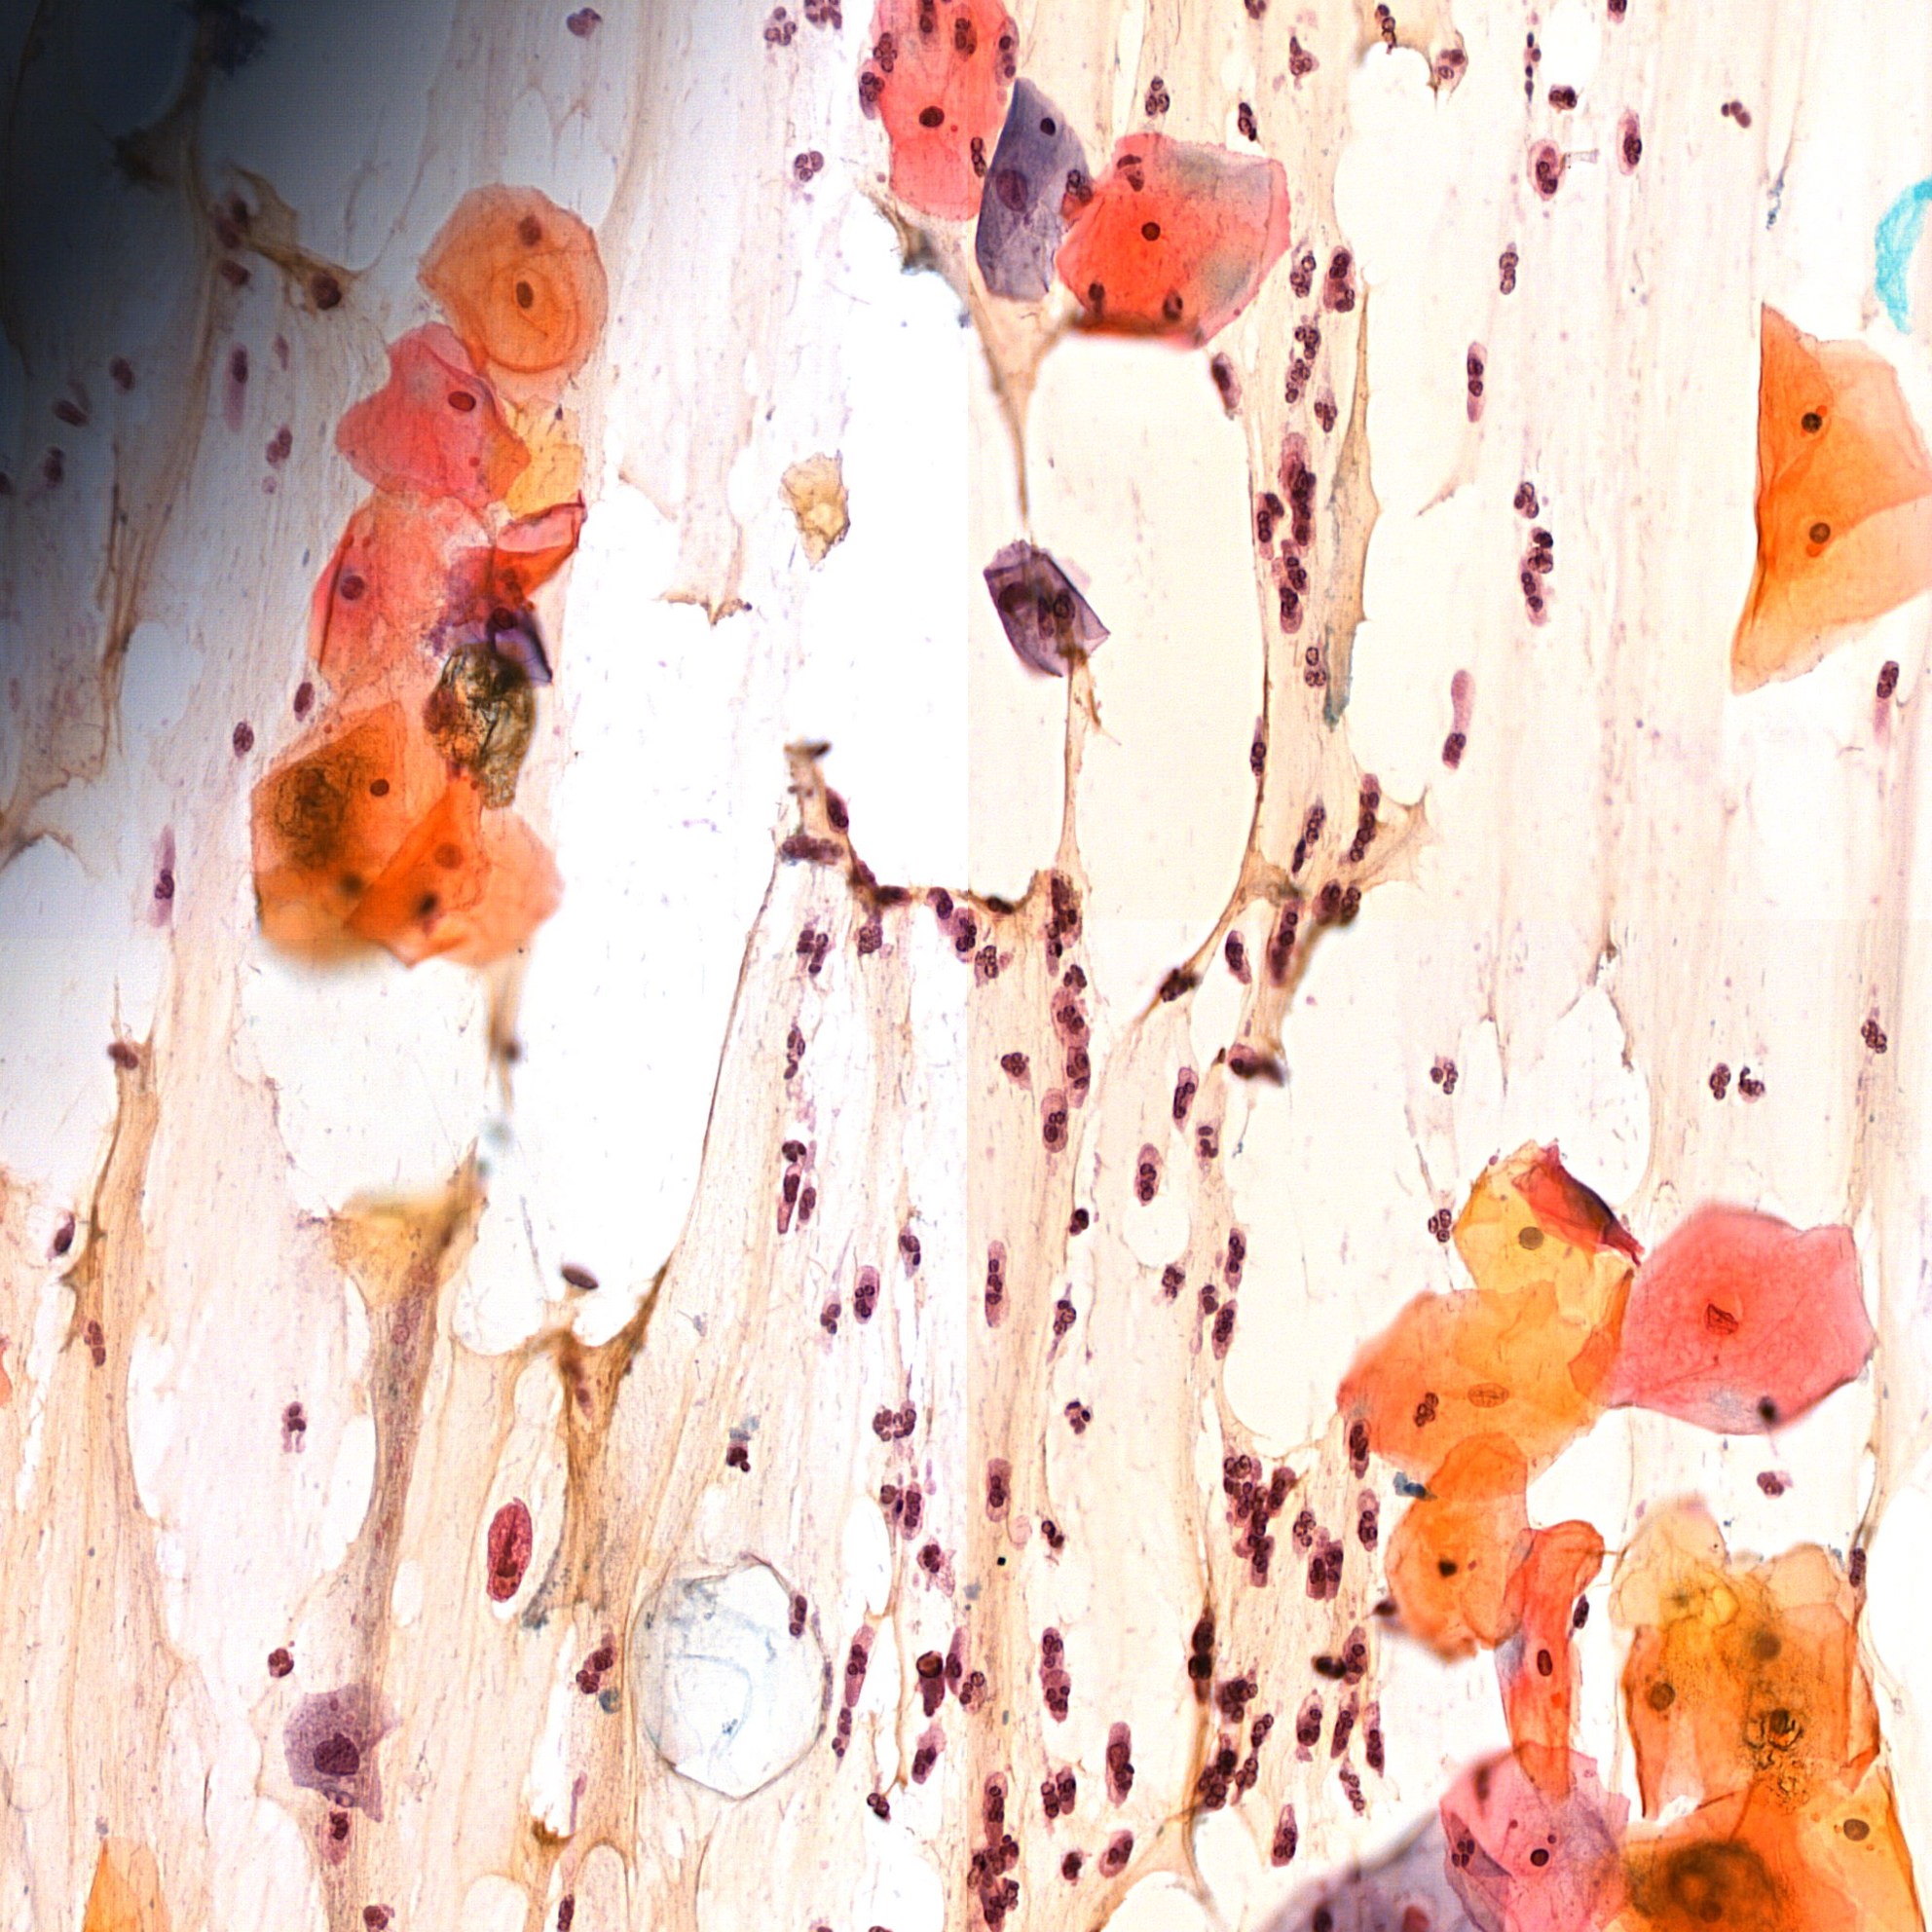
Conventional Pap smear, Papanicolaou stain, scanned with a 20x objective.
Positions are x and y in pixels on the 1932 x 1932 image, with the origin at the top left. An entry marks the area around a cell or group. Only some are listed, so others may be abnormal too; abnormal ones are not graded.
1. No epithelial abnormality (NILM): x=1029, y=200
2. No epithelial abnormality (NILM): x=1046, y=611
3. Abnormal epithelial cells: x=338, y=1748
4. No epithelial abnormality (NILM): x=1416, y=1883